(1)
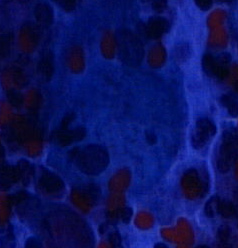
Cervical cytology (conventional smear), Papanicolaou stain.
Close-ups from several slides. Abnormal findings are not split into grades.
Read as not interpretable.
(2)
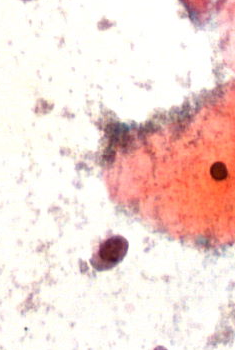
Not interpretable.
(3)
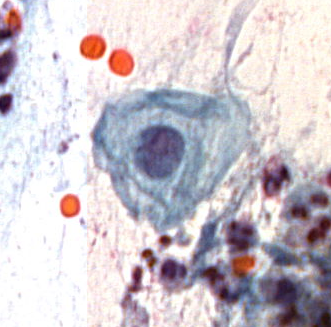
Interpretation: epithelial cell abnormality.
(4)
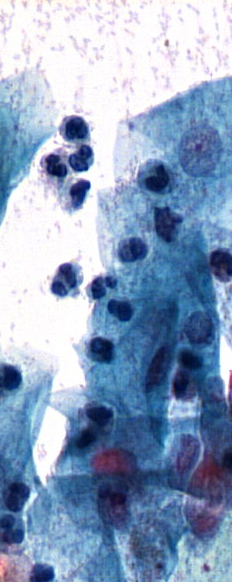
Interpretation: normal, NILM.
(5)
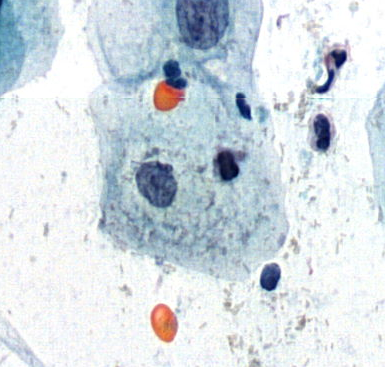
Read as epithelial cell abnormality.